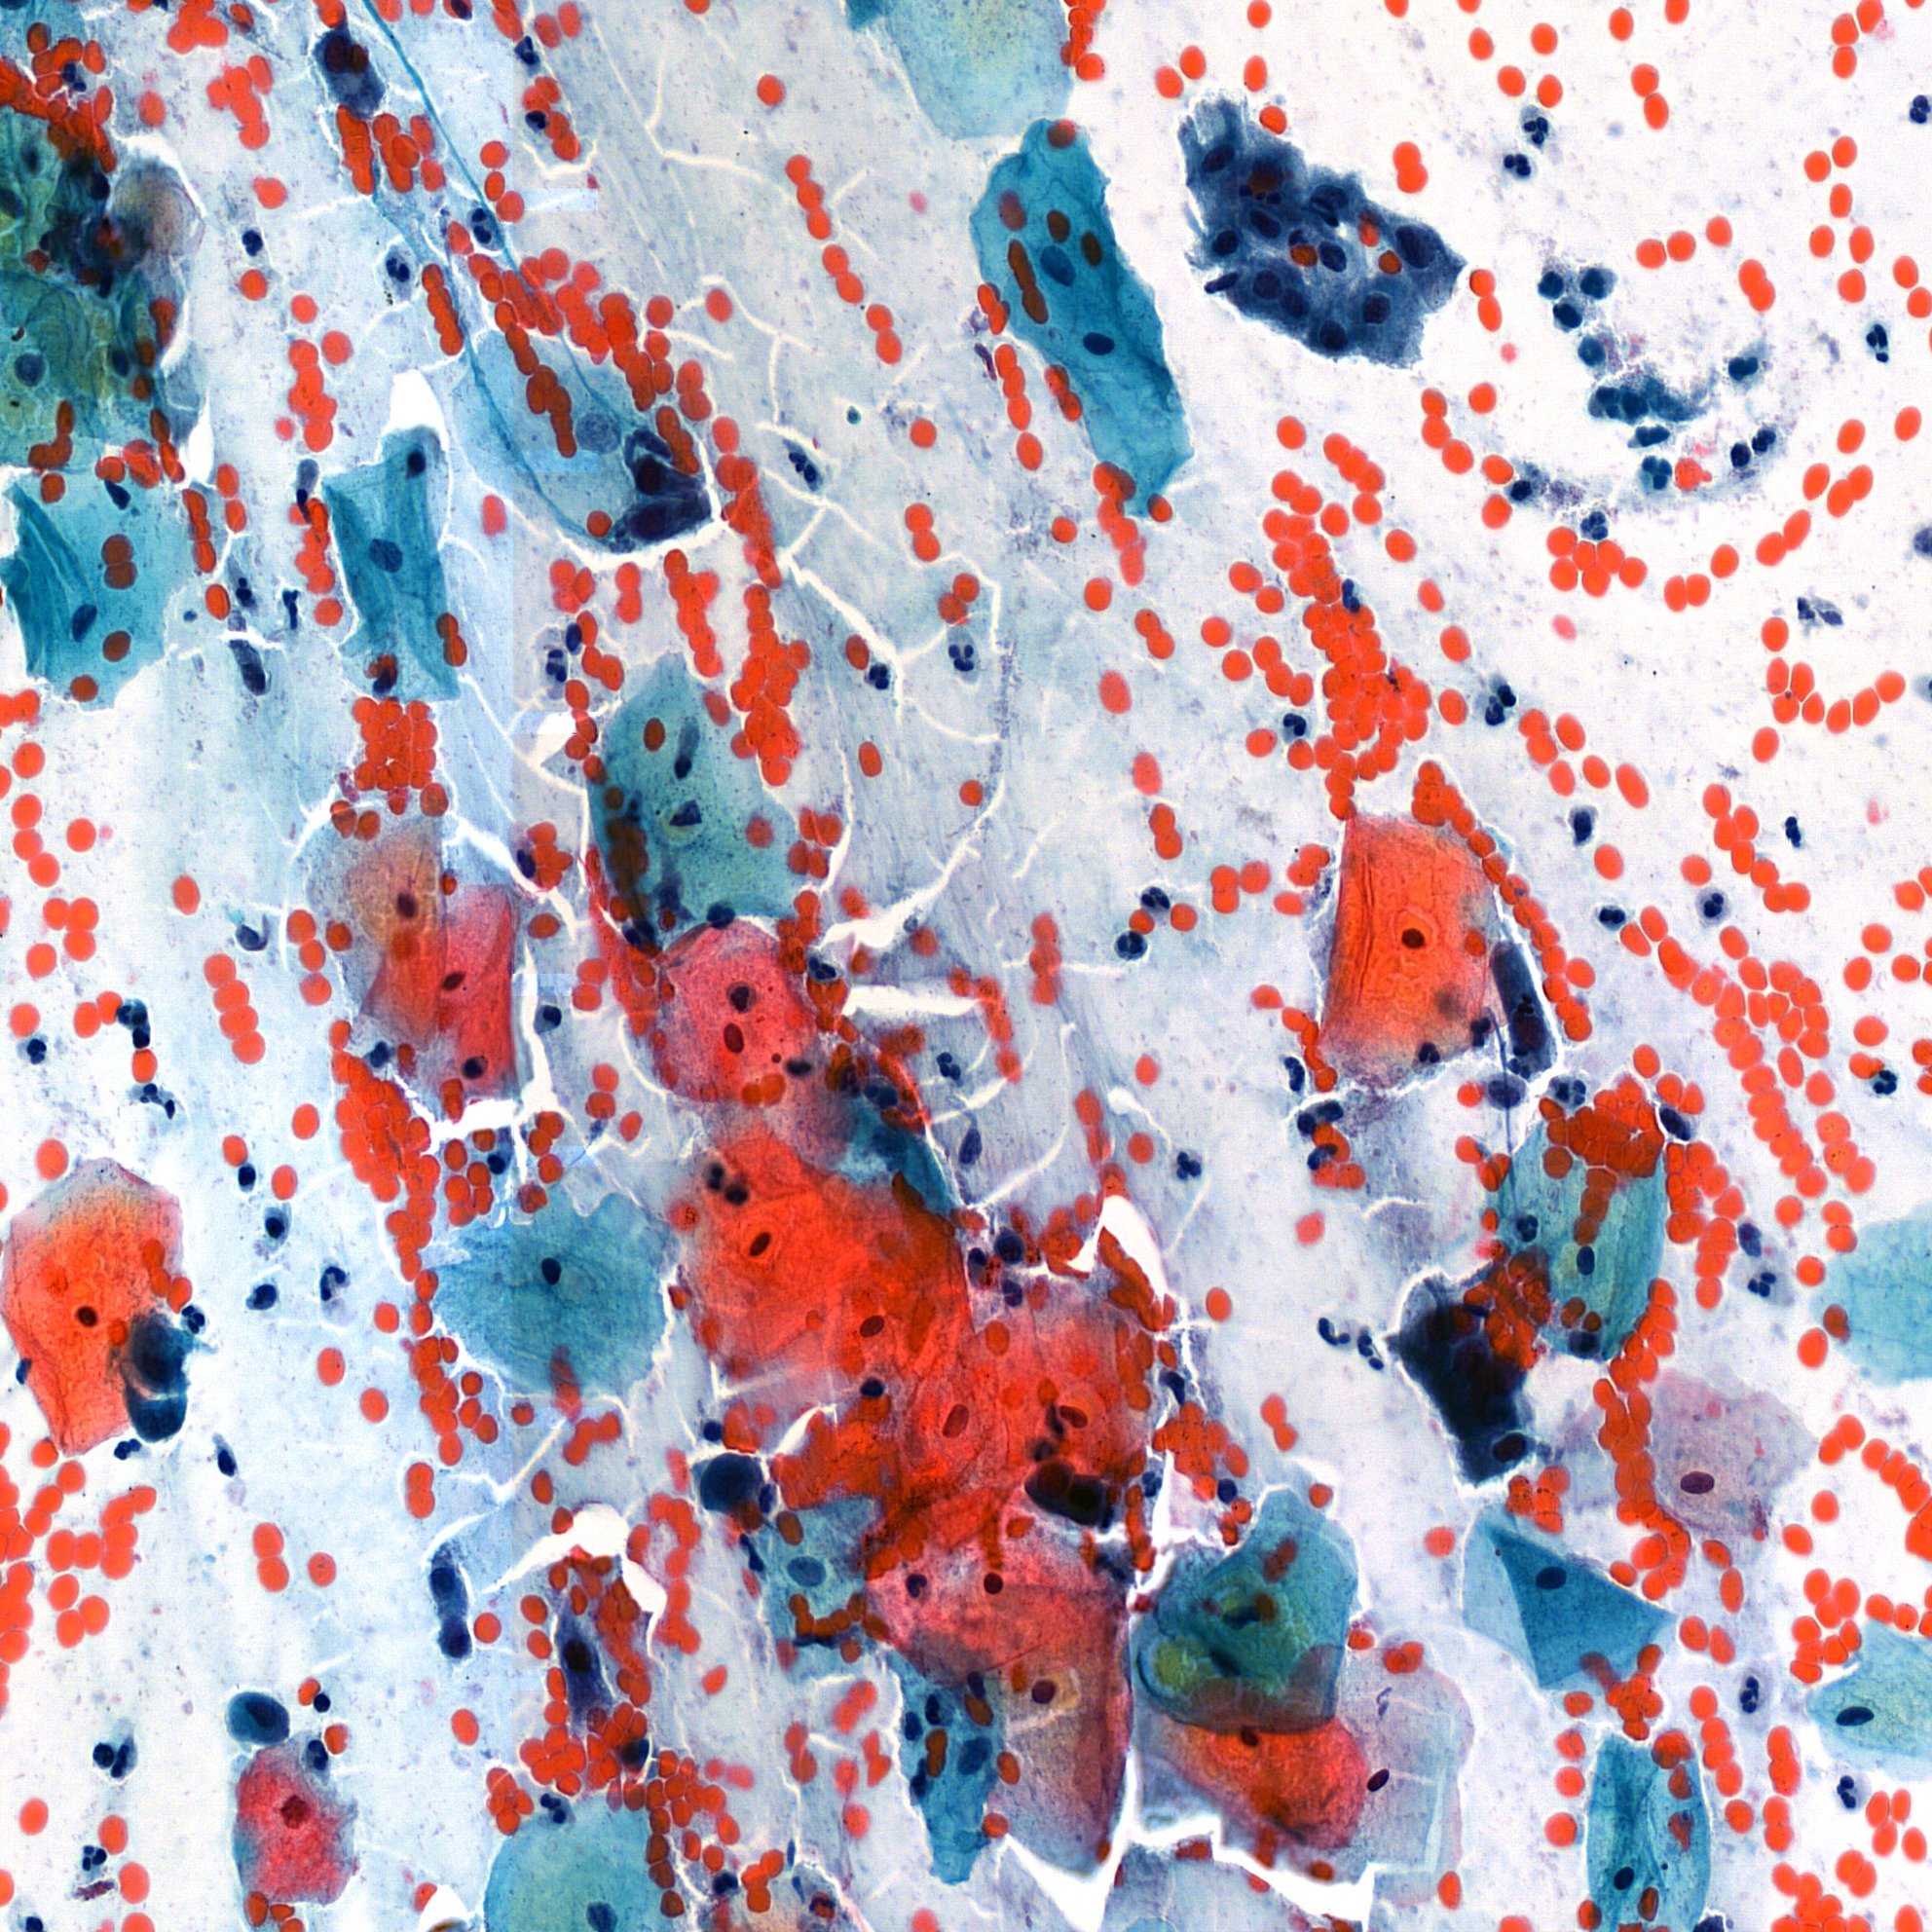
Conventional Pap smear, Papanicolaou stain, scanned with a 20x objective.
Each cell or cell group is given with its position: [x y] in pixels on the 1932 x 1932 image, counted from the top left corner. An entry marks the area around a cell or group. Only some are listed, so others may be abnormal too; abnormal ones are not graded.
Not interpretable at [247 8]
Normal, NILM at [1077 307]
Not interpretable at [112 309]
Normal, NILM at [576 435]
Normal, NILM at [114 600]
Normal, NILM at [1403 947]
Normal, NILM at [446 962]
Normal, NILM at [550 1297]
Normal, NILM at [112 1331]
Normal, NILM at [1261 1591]
Not interpretable at [19 1597]
Normal, NILM at [1545 1614]
Normal, NILM at [1022 1659]
Normal, NILM at [1880 1715]
Normal, NILM at [1326 1783]
Normal, NILM at [1645 1816]